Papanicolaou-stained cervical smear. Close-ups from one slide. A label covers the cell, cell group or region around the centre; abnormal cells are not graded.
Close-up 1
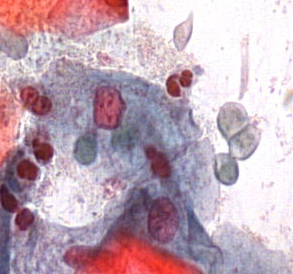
Screening result: abnormal epithelial cells
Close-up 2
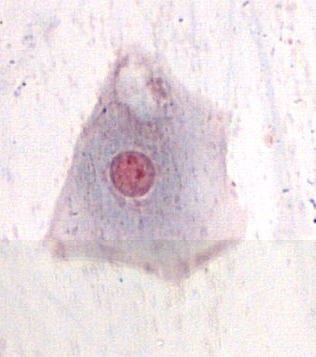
Screening result: normal, NILM